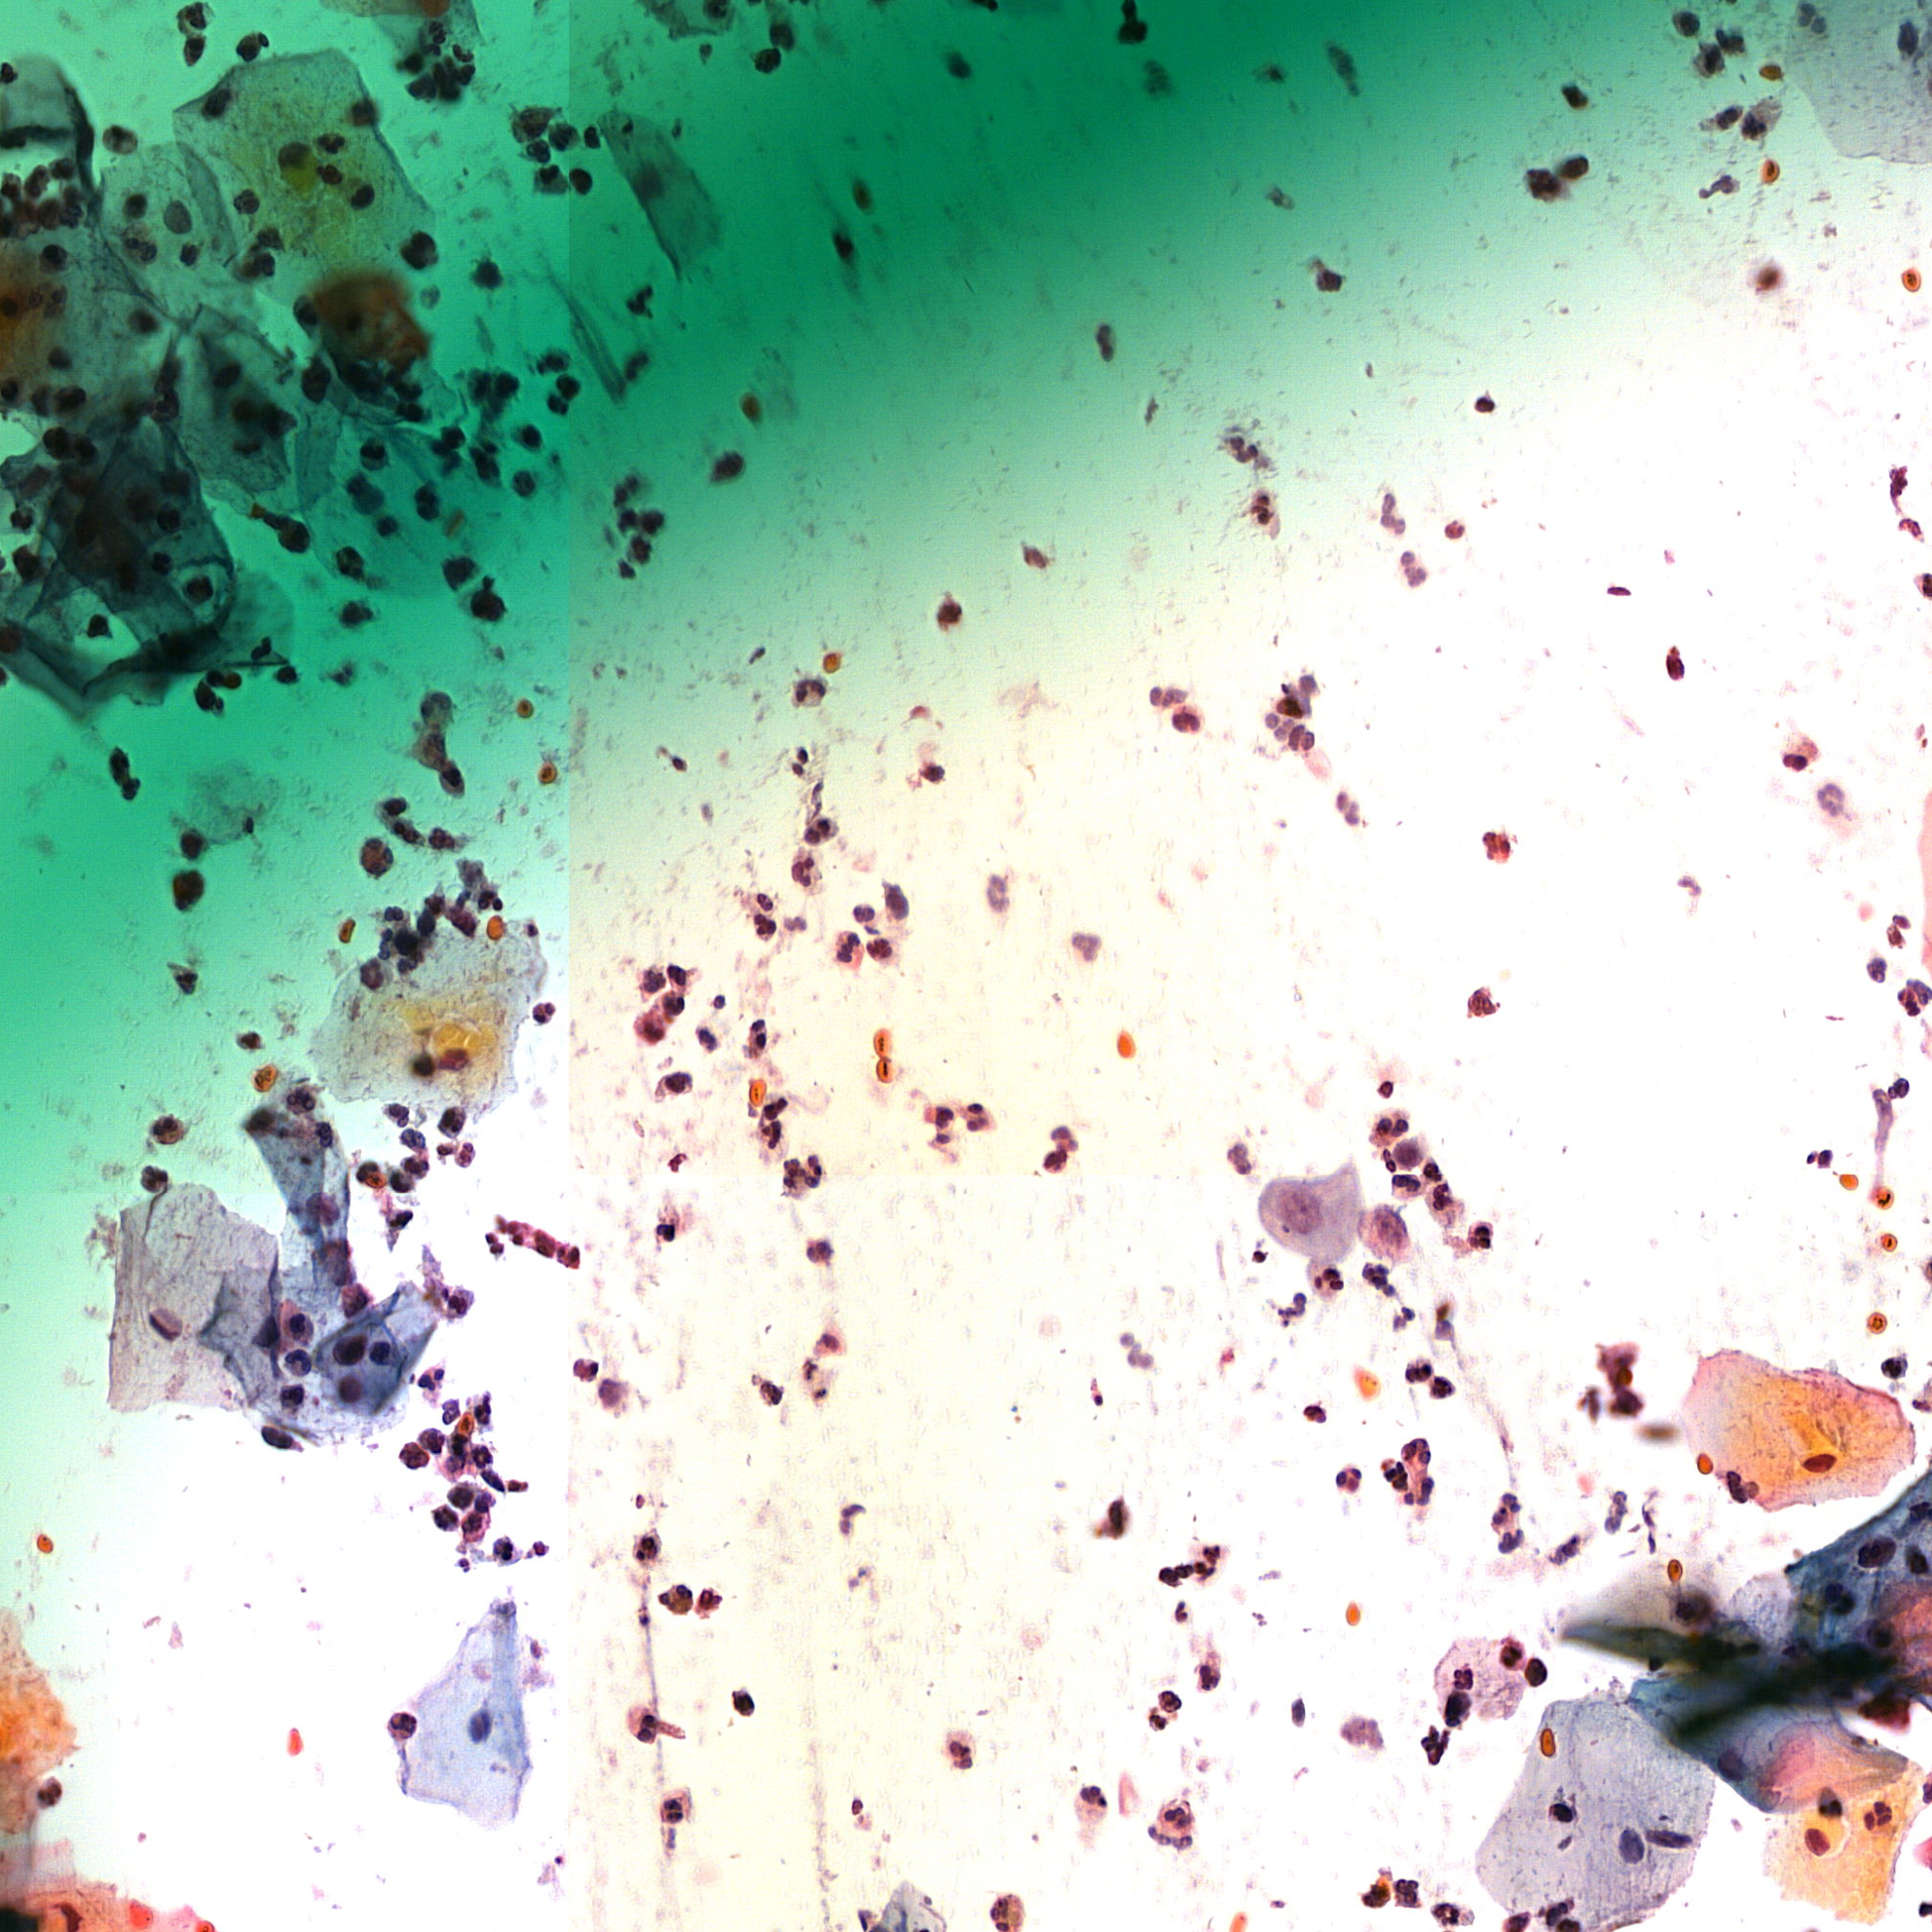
Conventional Pap smear, Papanicolaou stain, scanned with a 20x objective.
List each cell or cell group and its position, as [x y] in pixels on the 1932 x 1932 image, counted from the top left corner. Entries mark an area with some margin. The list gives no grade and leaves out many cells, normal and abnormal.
Normal, NILM: [443 1048]; [350 1358]; [505 1757]; [1598 1797]; [1841 1814]